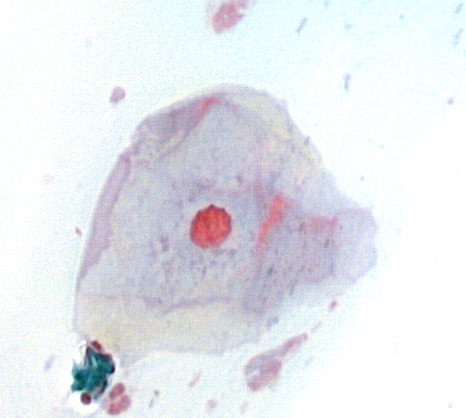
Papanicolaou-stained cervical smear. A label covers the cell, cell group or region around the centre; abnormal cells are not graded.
Classified as normal cells (NILM).